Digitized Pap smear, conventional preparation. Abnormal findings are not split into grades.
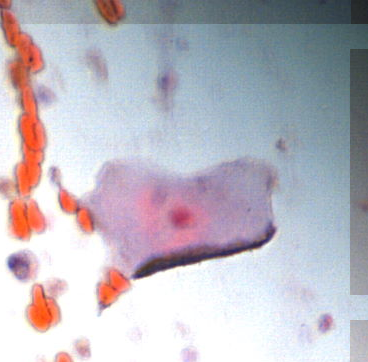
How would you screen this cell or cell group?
Seen here: not interpretable.